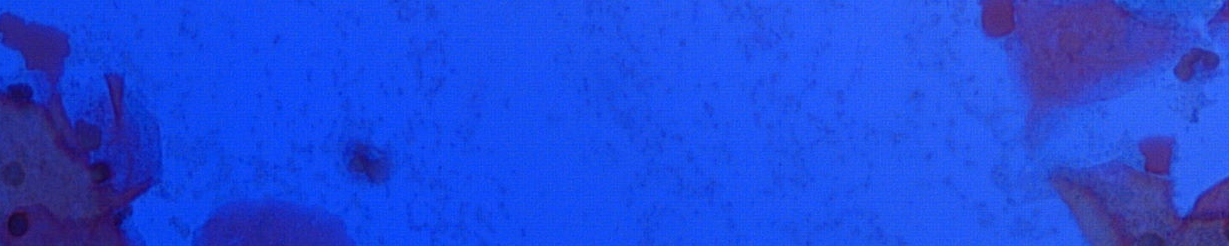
Conventional Pap smear, Papanicolaou stain, scanned with a 20x objective.
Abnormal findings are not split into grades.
Screening result: not suitable for evaluation